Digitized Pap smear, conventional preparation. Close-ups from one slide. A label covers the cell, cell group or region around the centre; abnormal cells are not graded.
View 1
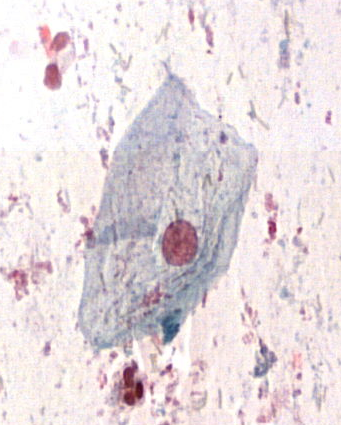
Screening result: negative for intraepithelial lesion or malignancy (NILM)
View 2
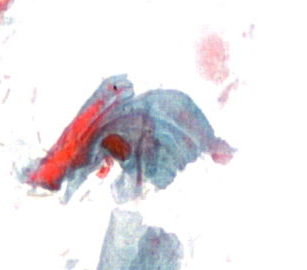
Screening result: negative for intraepithelial lesion or malignancy (NILM)
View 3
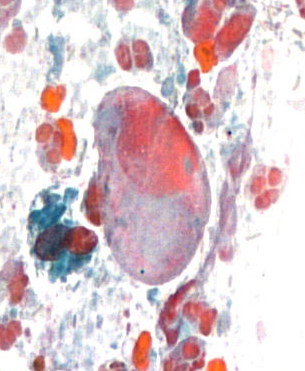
Screening result: abnormal epithelial cells
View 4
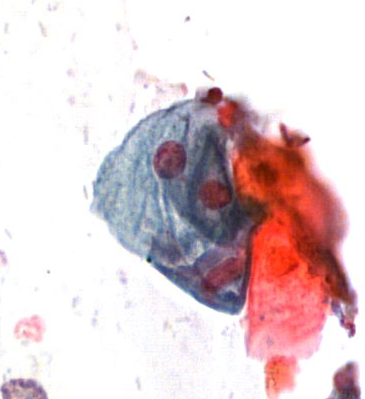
Screening result: negative for intraepithelial lesion or malignancy (NILM)